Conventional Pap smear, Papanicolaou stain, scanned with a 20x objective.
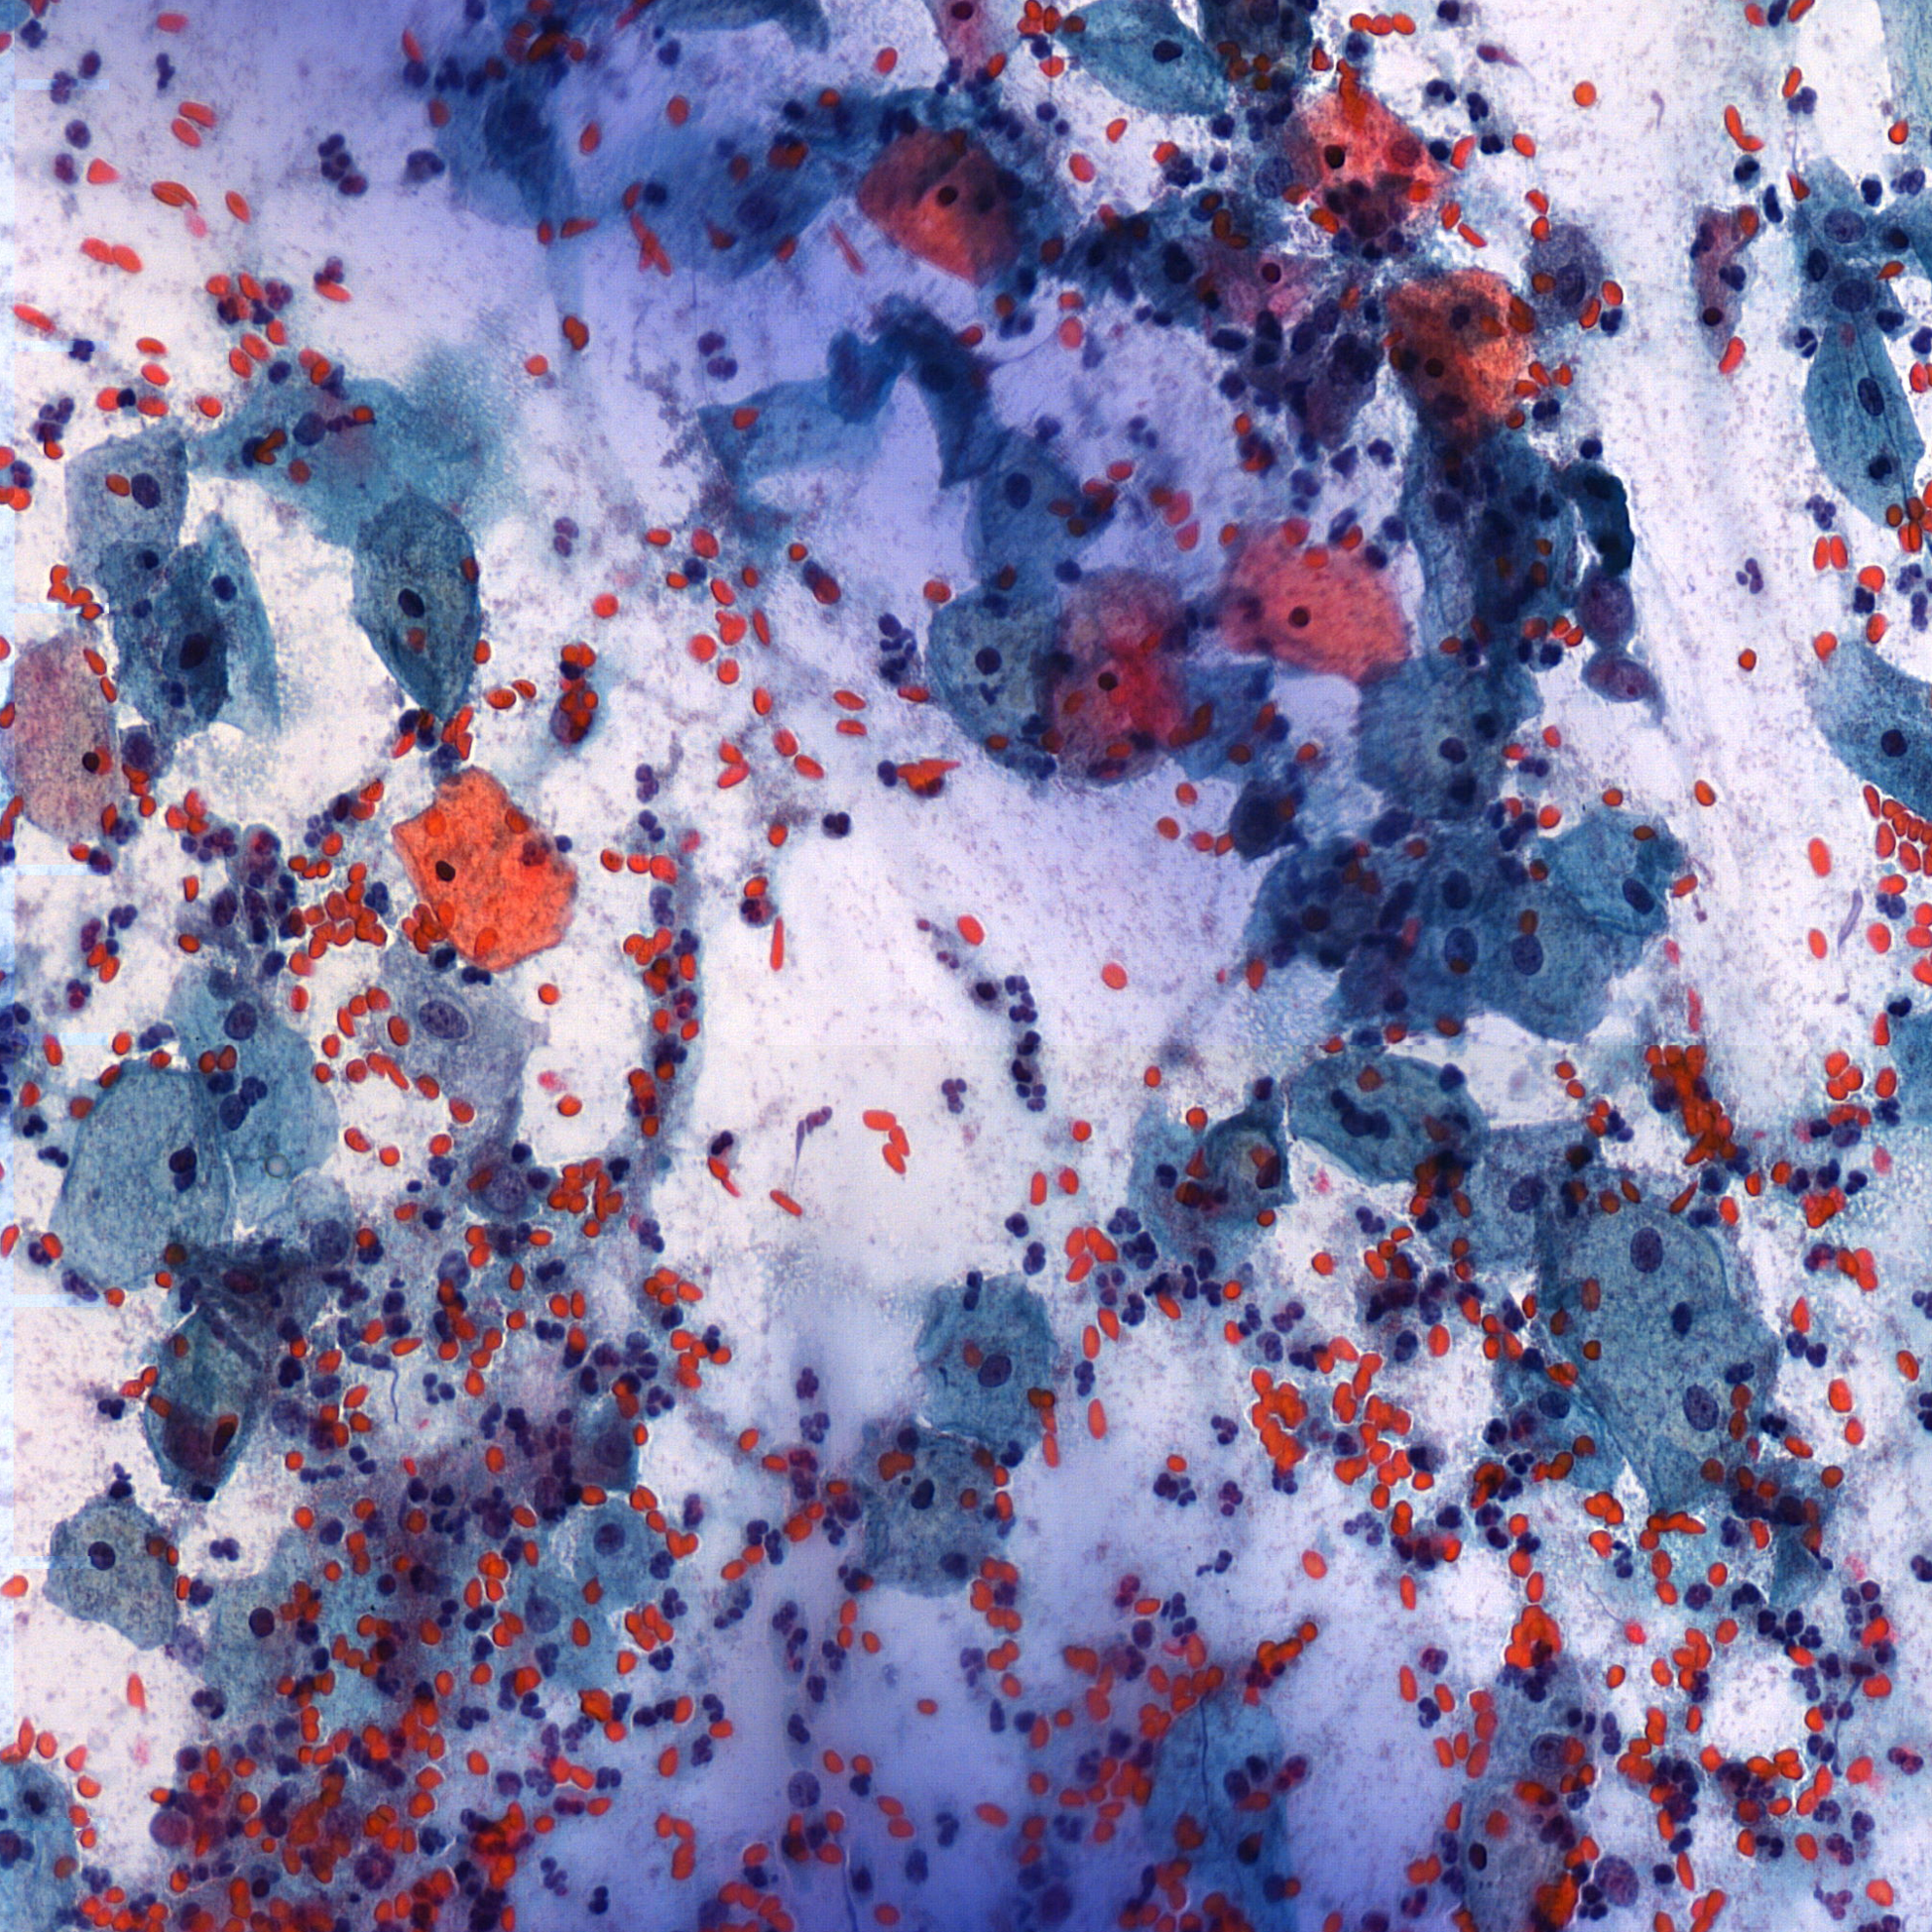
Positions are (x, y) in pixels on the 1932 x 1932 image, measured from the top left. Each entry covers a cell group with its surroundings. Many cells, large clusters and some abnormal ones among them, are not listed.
Normal, NILM: (1462, 343); (1876, 719); (1208, 1217); (1009, 1347)
Unsuitable for assessment: (295, 42); (1915, 53); (317, 208); (582, 283); (17, 1048); (1105, 1505)